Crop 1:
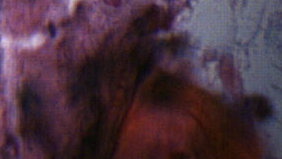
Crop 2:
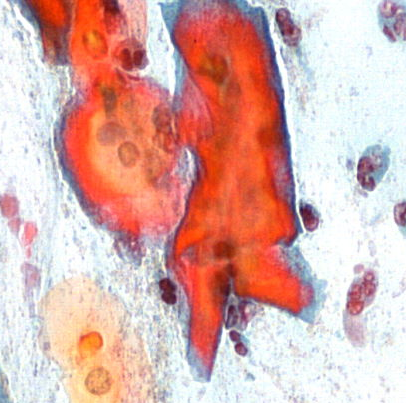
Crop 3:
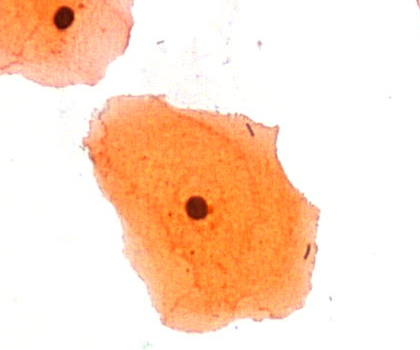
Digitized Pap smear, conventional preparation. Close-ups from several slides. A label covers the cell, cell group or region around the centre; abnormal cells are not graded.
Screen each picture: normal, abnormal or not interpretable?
Crop 1: not interpretable
Crop 2: normal cells (NILM)
Crop 3: normal cells (NILM)